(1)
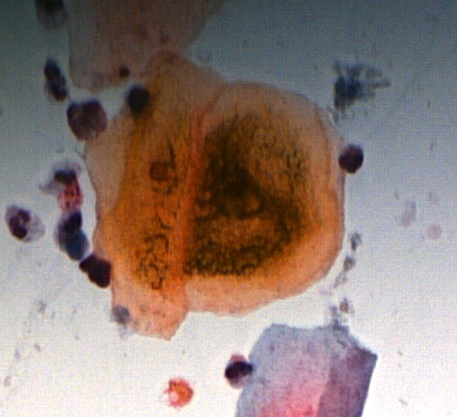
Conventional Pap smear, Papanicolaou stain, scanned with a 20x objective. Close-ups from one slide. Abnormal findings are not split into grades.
Screening result: no epithelial abnormality (NILM)
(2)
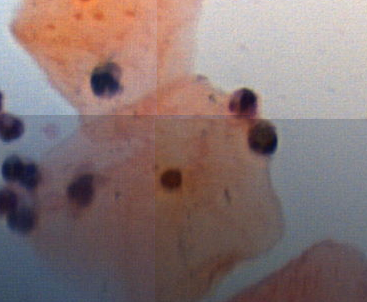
Screening result: no epithelial abnormality (NILM)
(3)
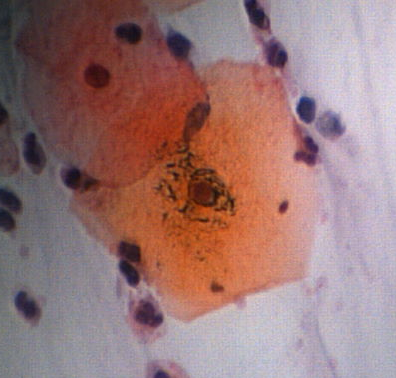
Screening result: no epithelial abnormality (NILM)
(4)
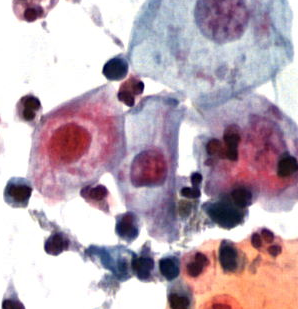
Screening result: epithelial cell abnormality
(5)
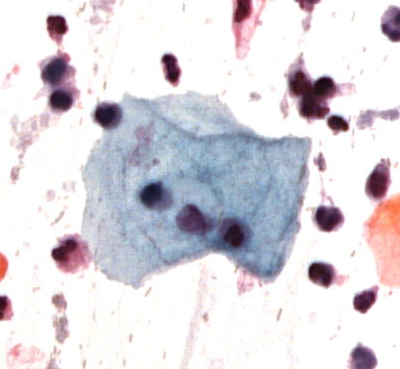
Screening result: no epithelial abnormality (NILM)